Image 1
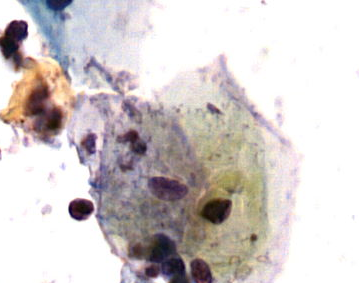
Digitized Pap smear, conventional preparation.
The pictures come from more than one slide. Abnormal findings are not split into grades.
Read as negative for intraepithelial lesion or malignancy (NILM).
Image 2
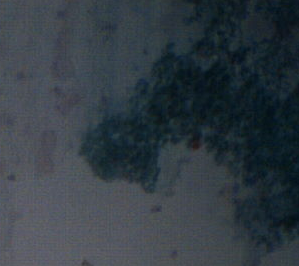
Interpretation: not suitable for evaluation.
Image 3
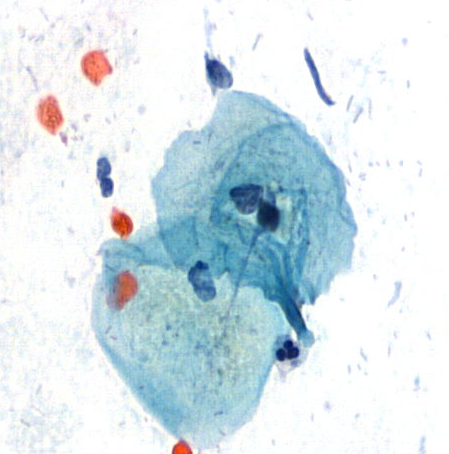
Negative for intraepithelial lesion or malignancy (NILM).
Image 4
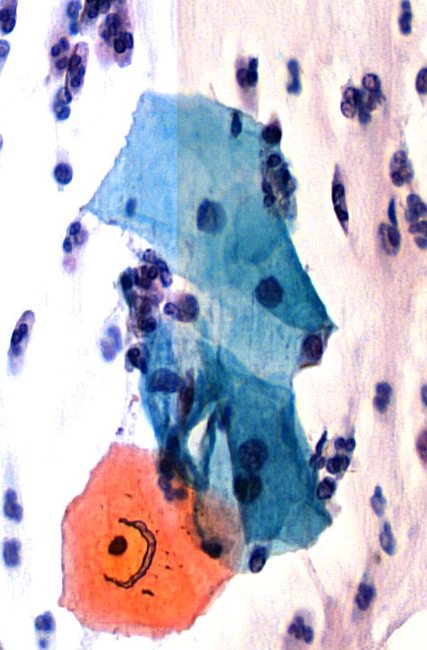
Seen here: negative for intraepithelial lesion or malignancy (NILM).
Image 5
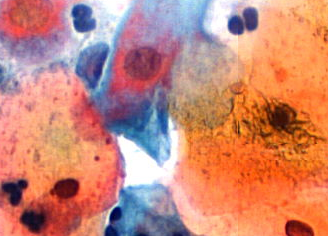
Classified as negative for intraepithelial lesion or malignancy (NILM).